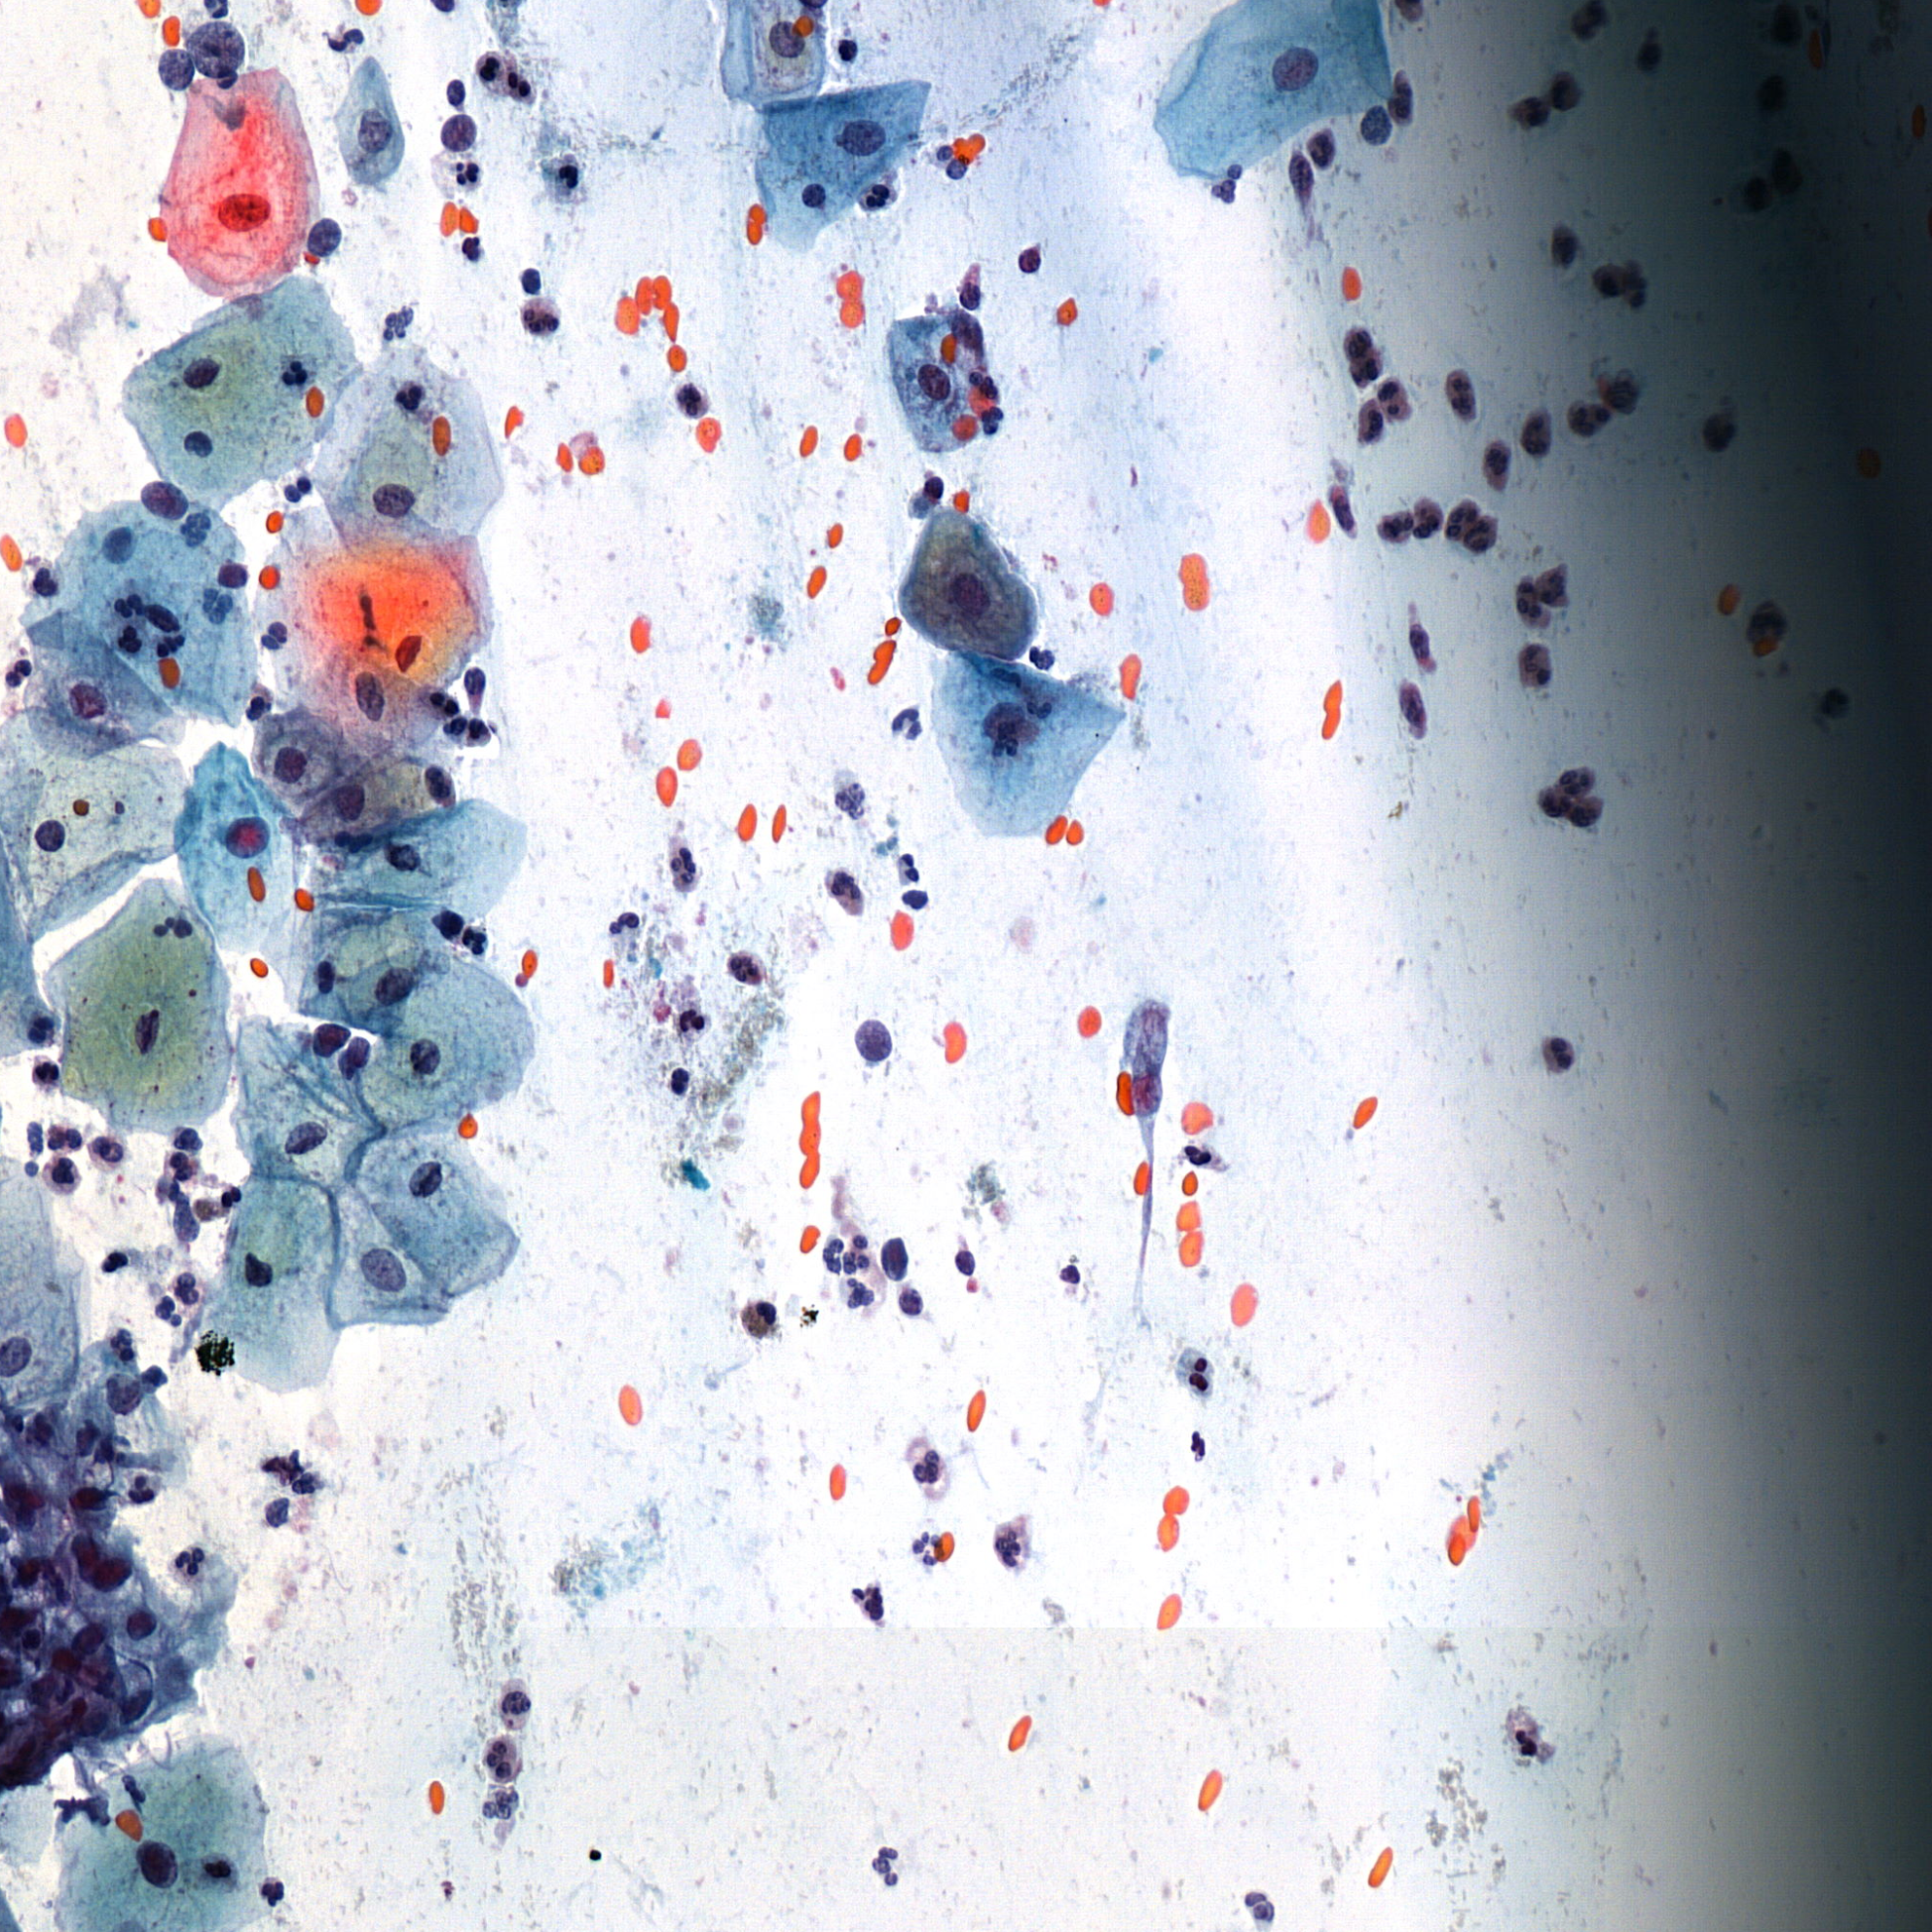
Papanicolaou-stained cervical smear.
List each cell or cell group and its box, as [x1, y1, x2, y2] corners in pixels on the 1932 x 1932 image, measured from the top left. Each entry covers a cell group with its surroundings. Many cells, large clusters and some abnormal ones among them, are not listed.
No epithelial abnormality (NILM): [1065, 0, 1478, 273]; [800, 432, 1212, 922]